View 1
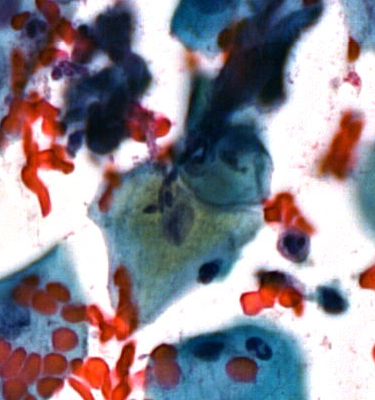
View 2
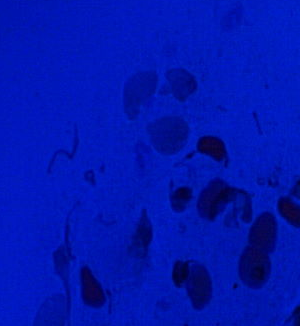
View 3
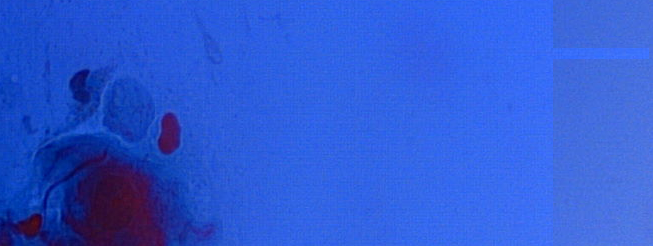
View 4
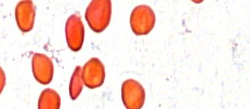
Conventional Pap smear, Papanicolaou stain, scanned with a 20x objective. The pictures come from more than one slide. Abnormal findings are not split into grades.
View 1: normal cells (NILM)
View 2: not suitable for evaluation
View 3: not suitable for evaluation
View 4: not suitable for evaluation